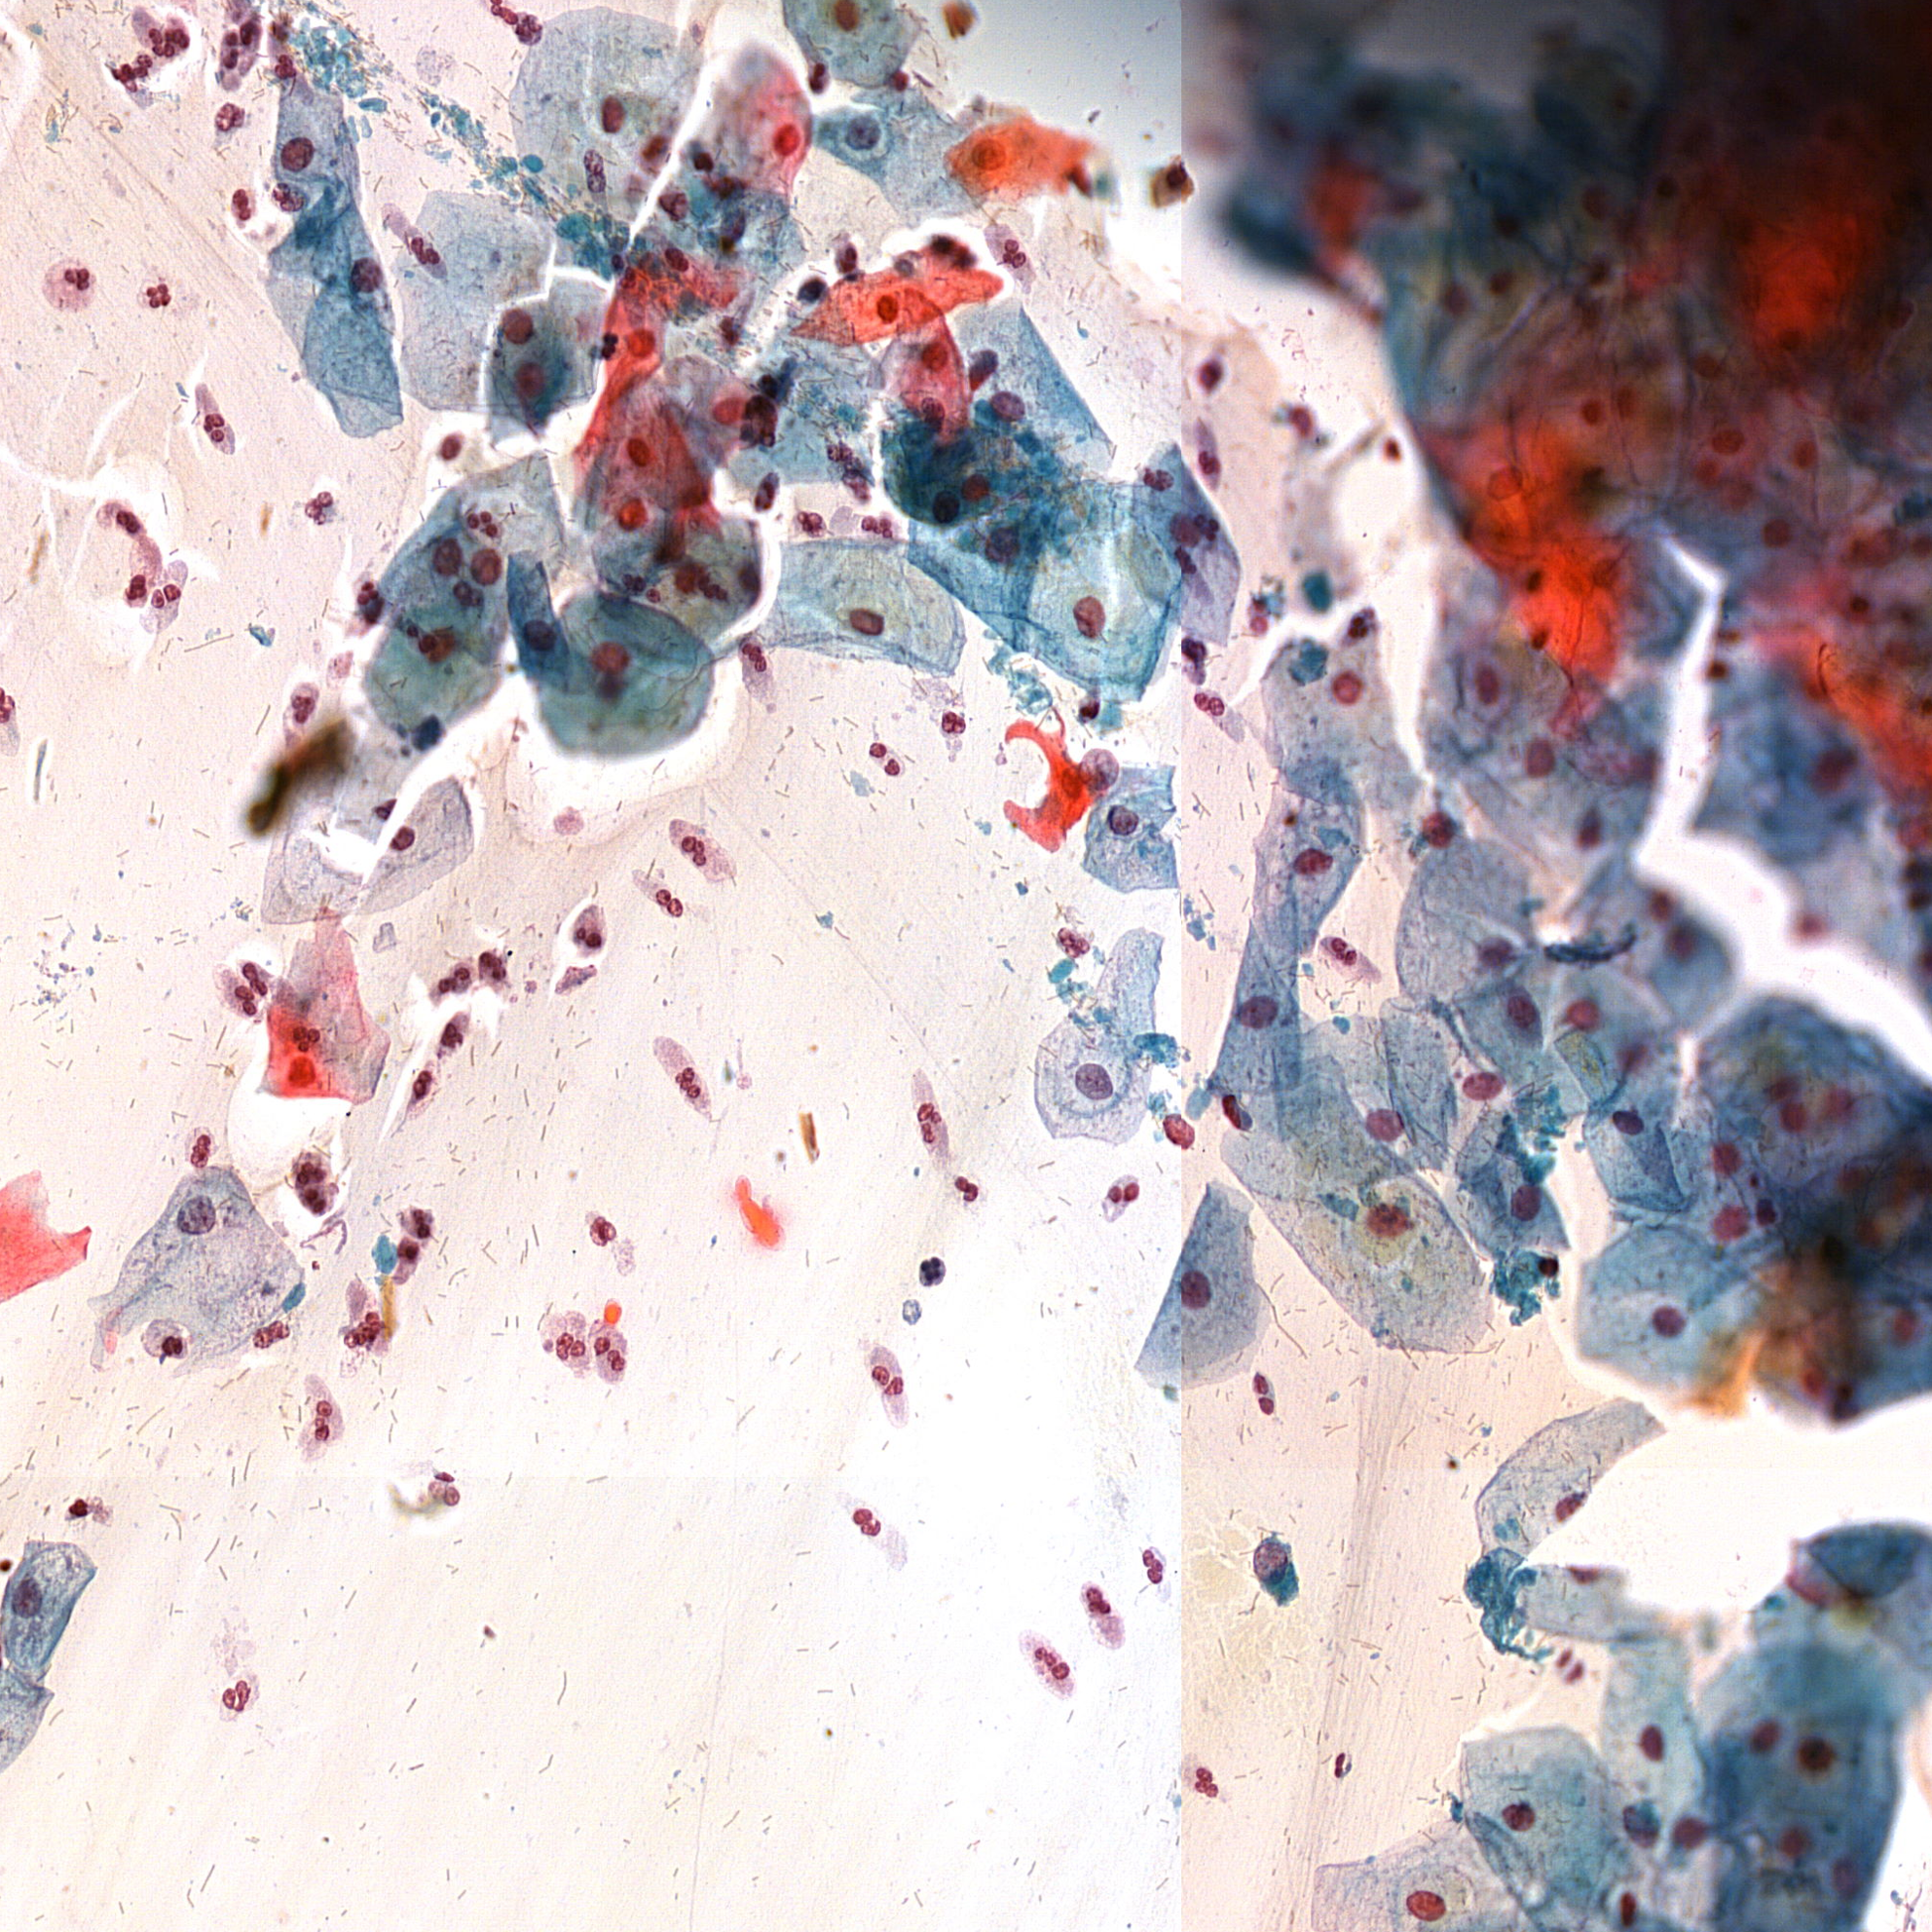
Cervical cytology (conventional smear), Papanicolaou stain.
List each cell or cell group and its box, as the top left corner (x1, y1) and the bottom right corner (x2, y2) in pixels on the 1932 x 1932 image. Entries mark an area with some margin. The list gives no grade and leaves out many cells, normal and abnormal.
- x1=482, y1=259, x2=809, y2=621: no epithelial abnormality (NILM)
- x1=688, y1=476, x2=941, y2=718: no epithelial abnormality (NILM)
- x1=166, y1=866, x2=459, y2=1198: no epithelial abnormality (NILM)
- x1=1388, y1=1471, x2=1602, y2=1690: unsuitable for assessment